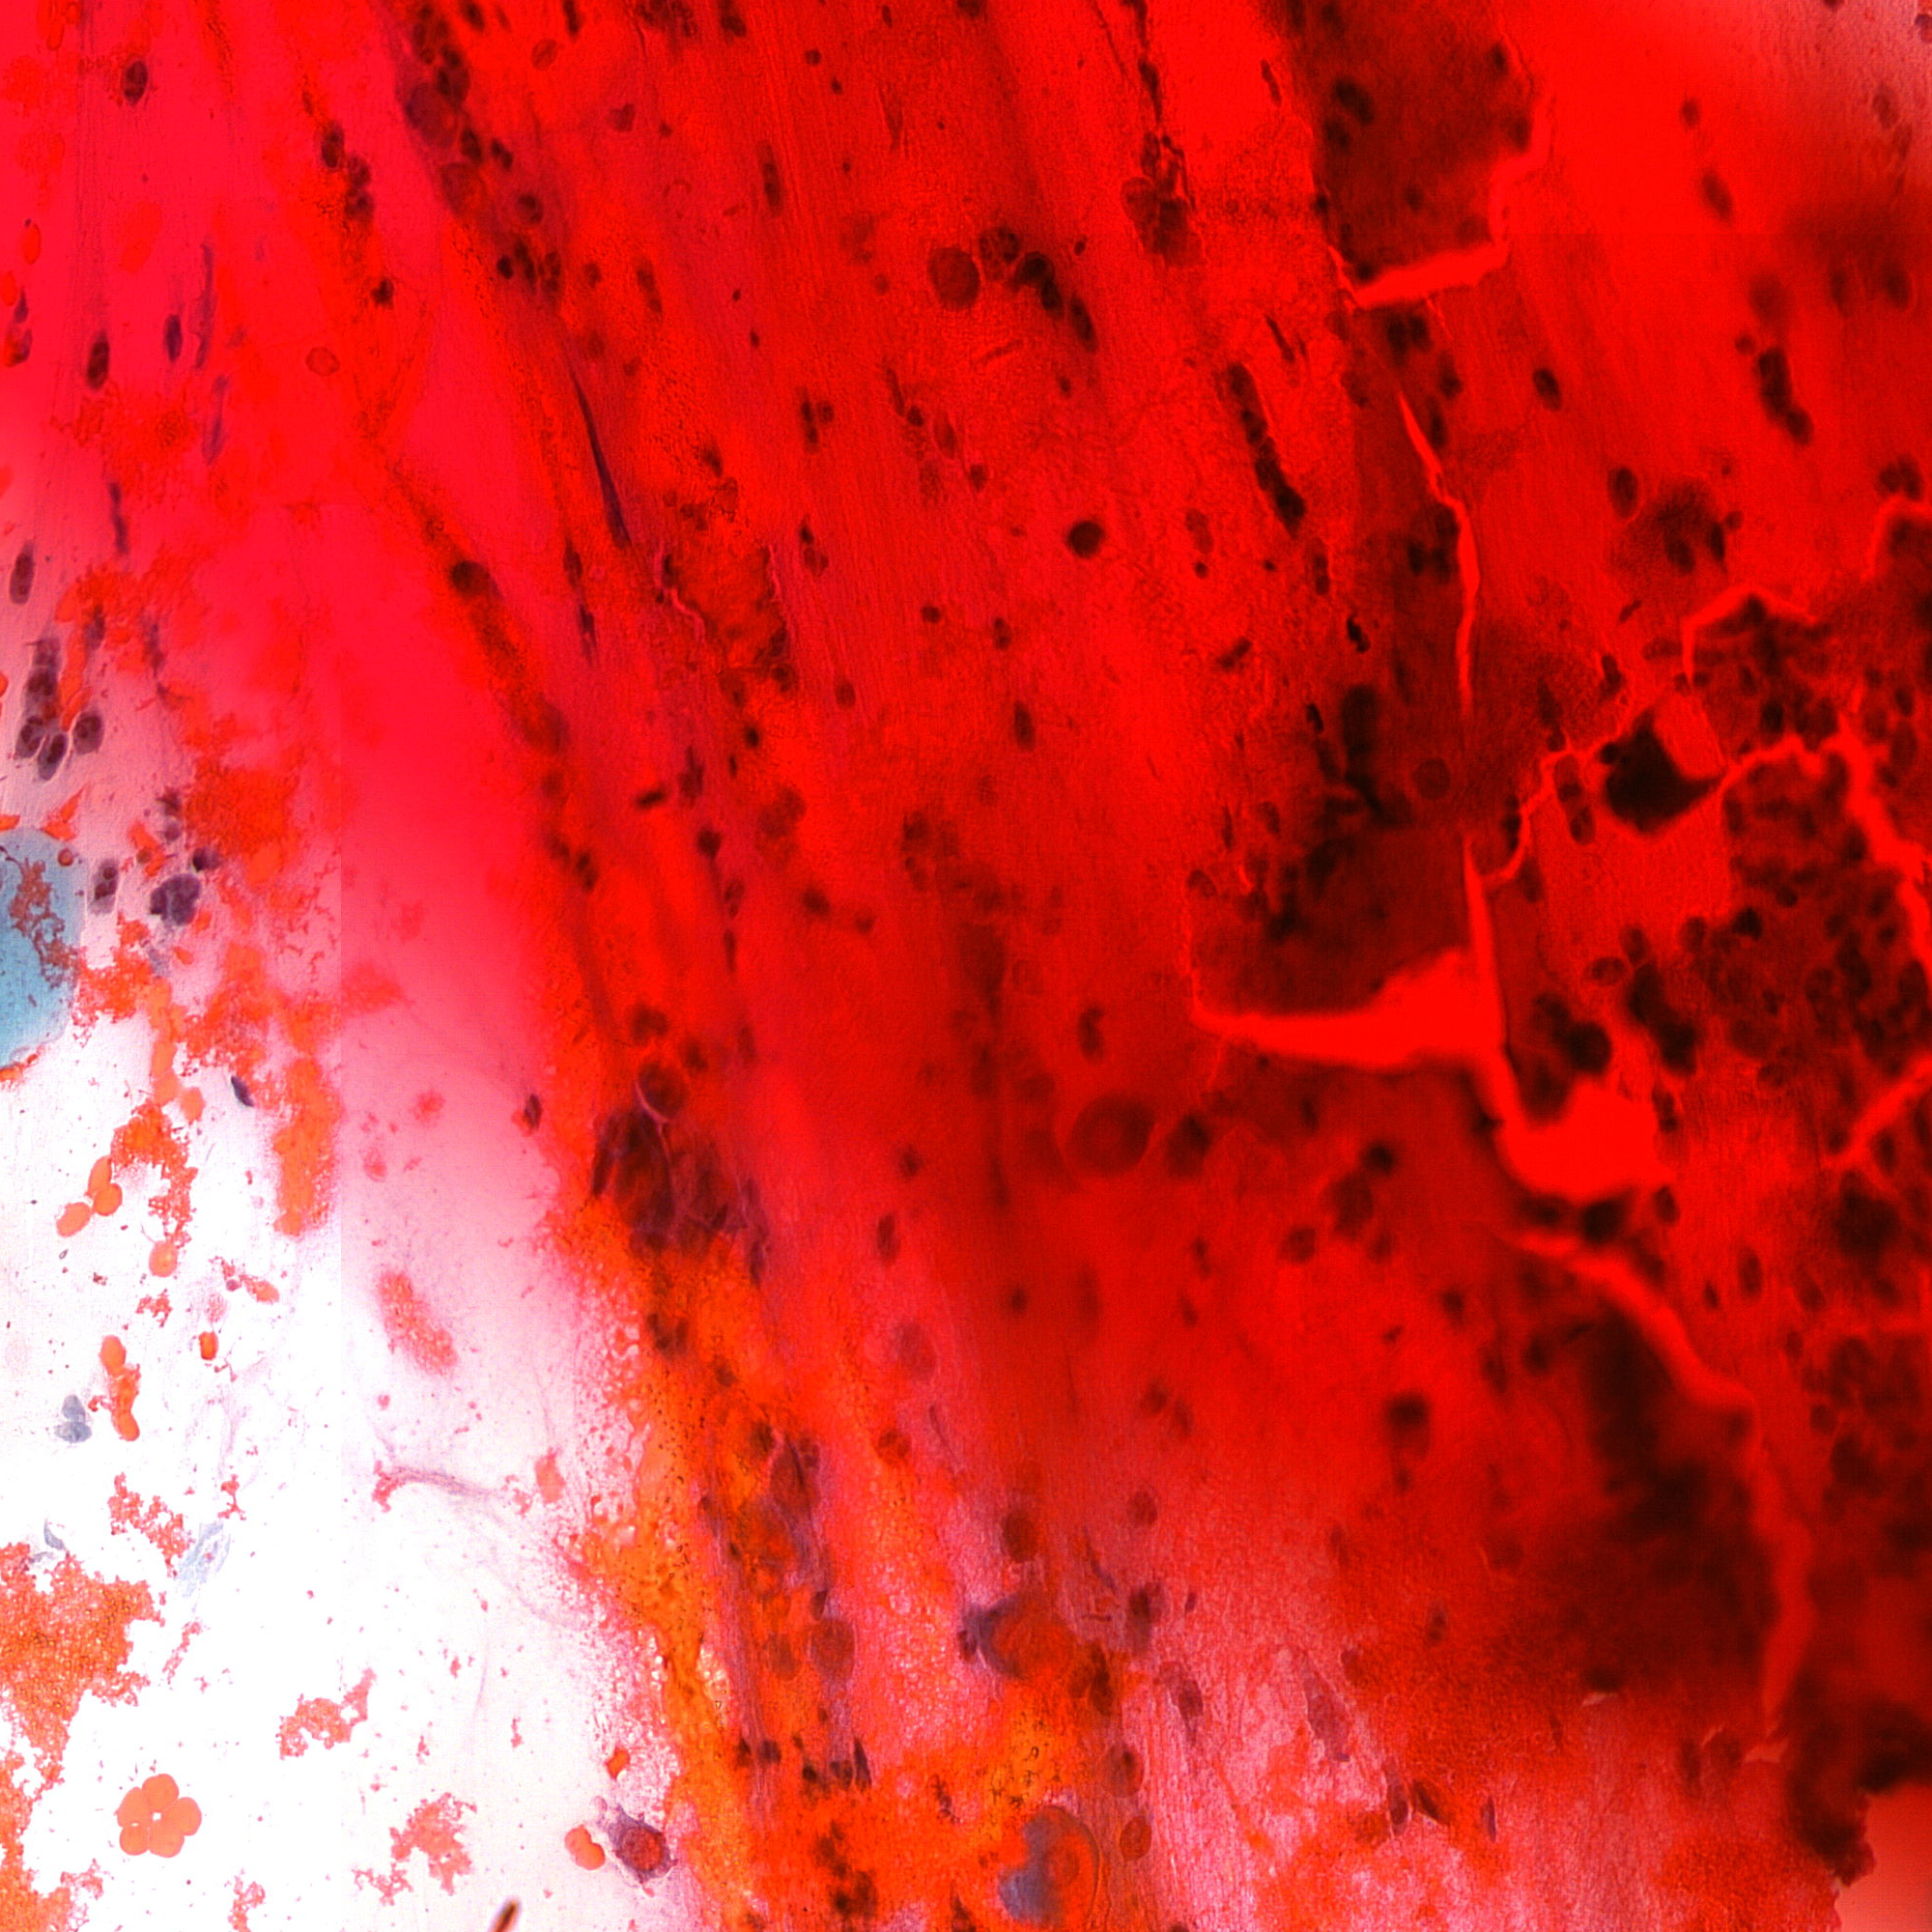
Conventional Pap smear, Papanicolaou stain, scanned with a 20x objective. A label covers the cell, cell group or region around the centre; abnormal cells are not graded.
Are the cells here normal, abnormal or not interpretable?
Classified as unsuitable for assessment.